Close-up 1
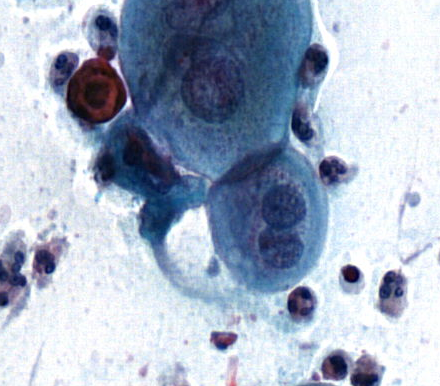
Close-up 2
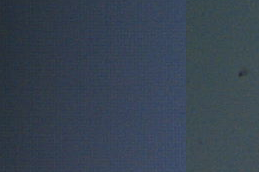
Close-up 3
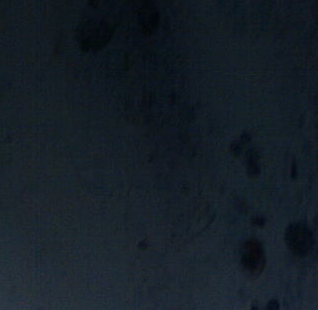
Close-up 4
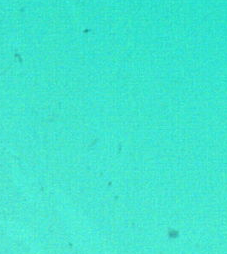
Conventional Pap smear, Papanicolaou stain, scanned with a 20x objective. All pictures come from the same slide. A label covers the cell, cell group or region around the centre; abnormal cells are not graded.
Close-up 1: unsuitable for assessment
Close-up 2: unsuitable for assessment
Close-up 3: unsuitable for assessment
Close-up 4: unsuitable for assessment